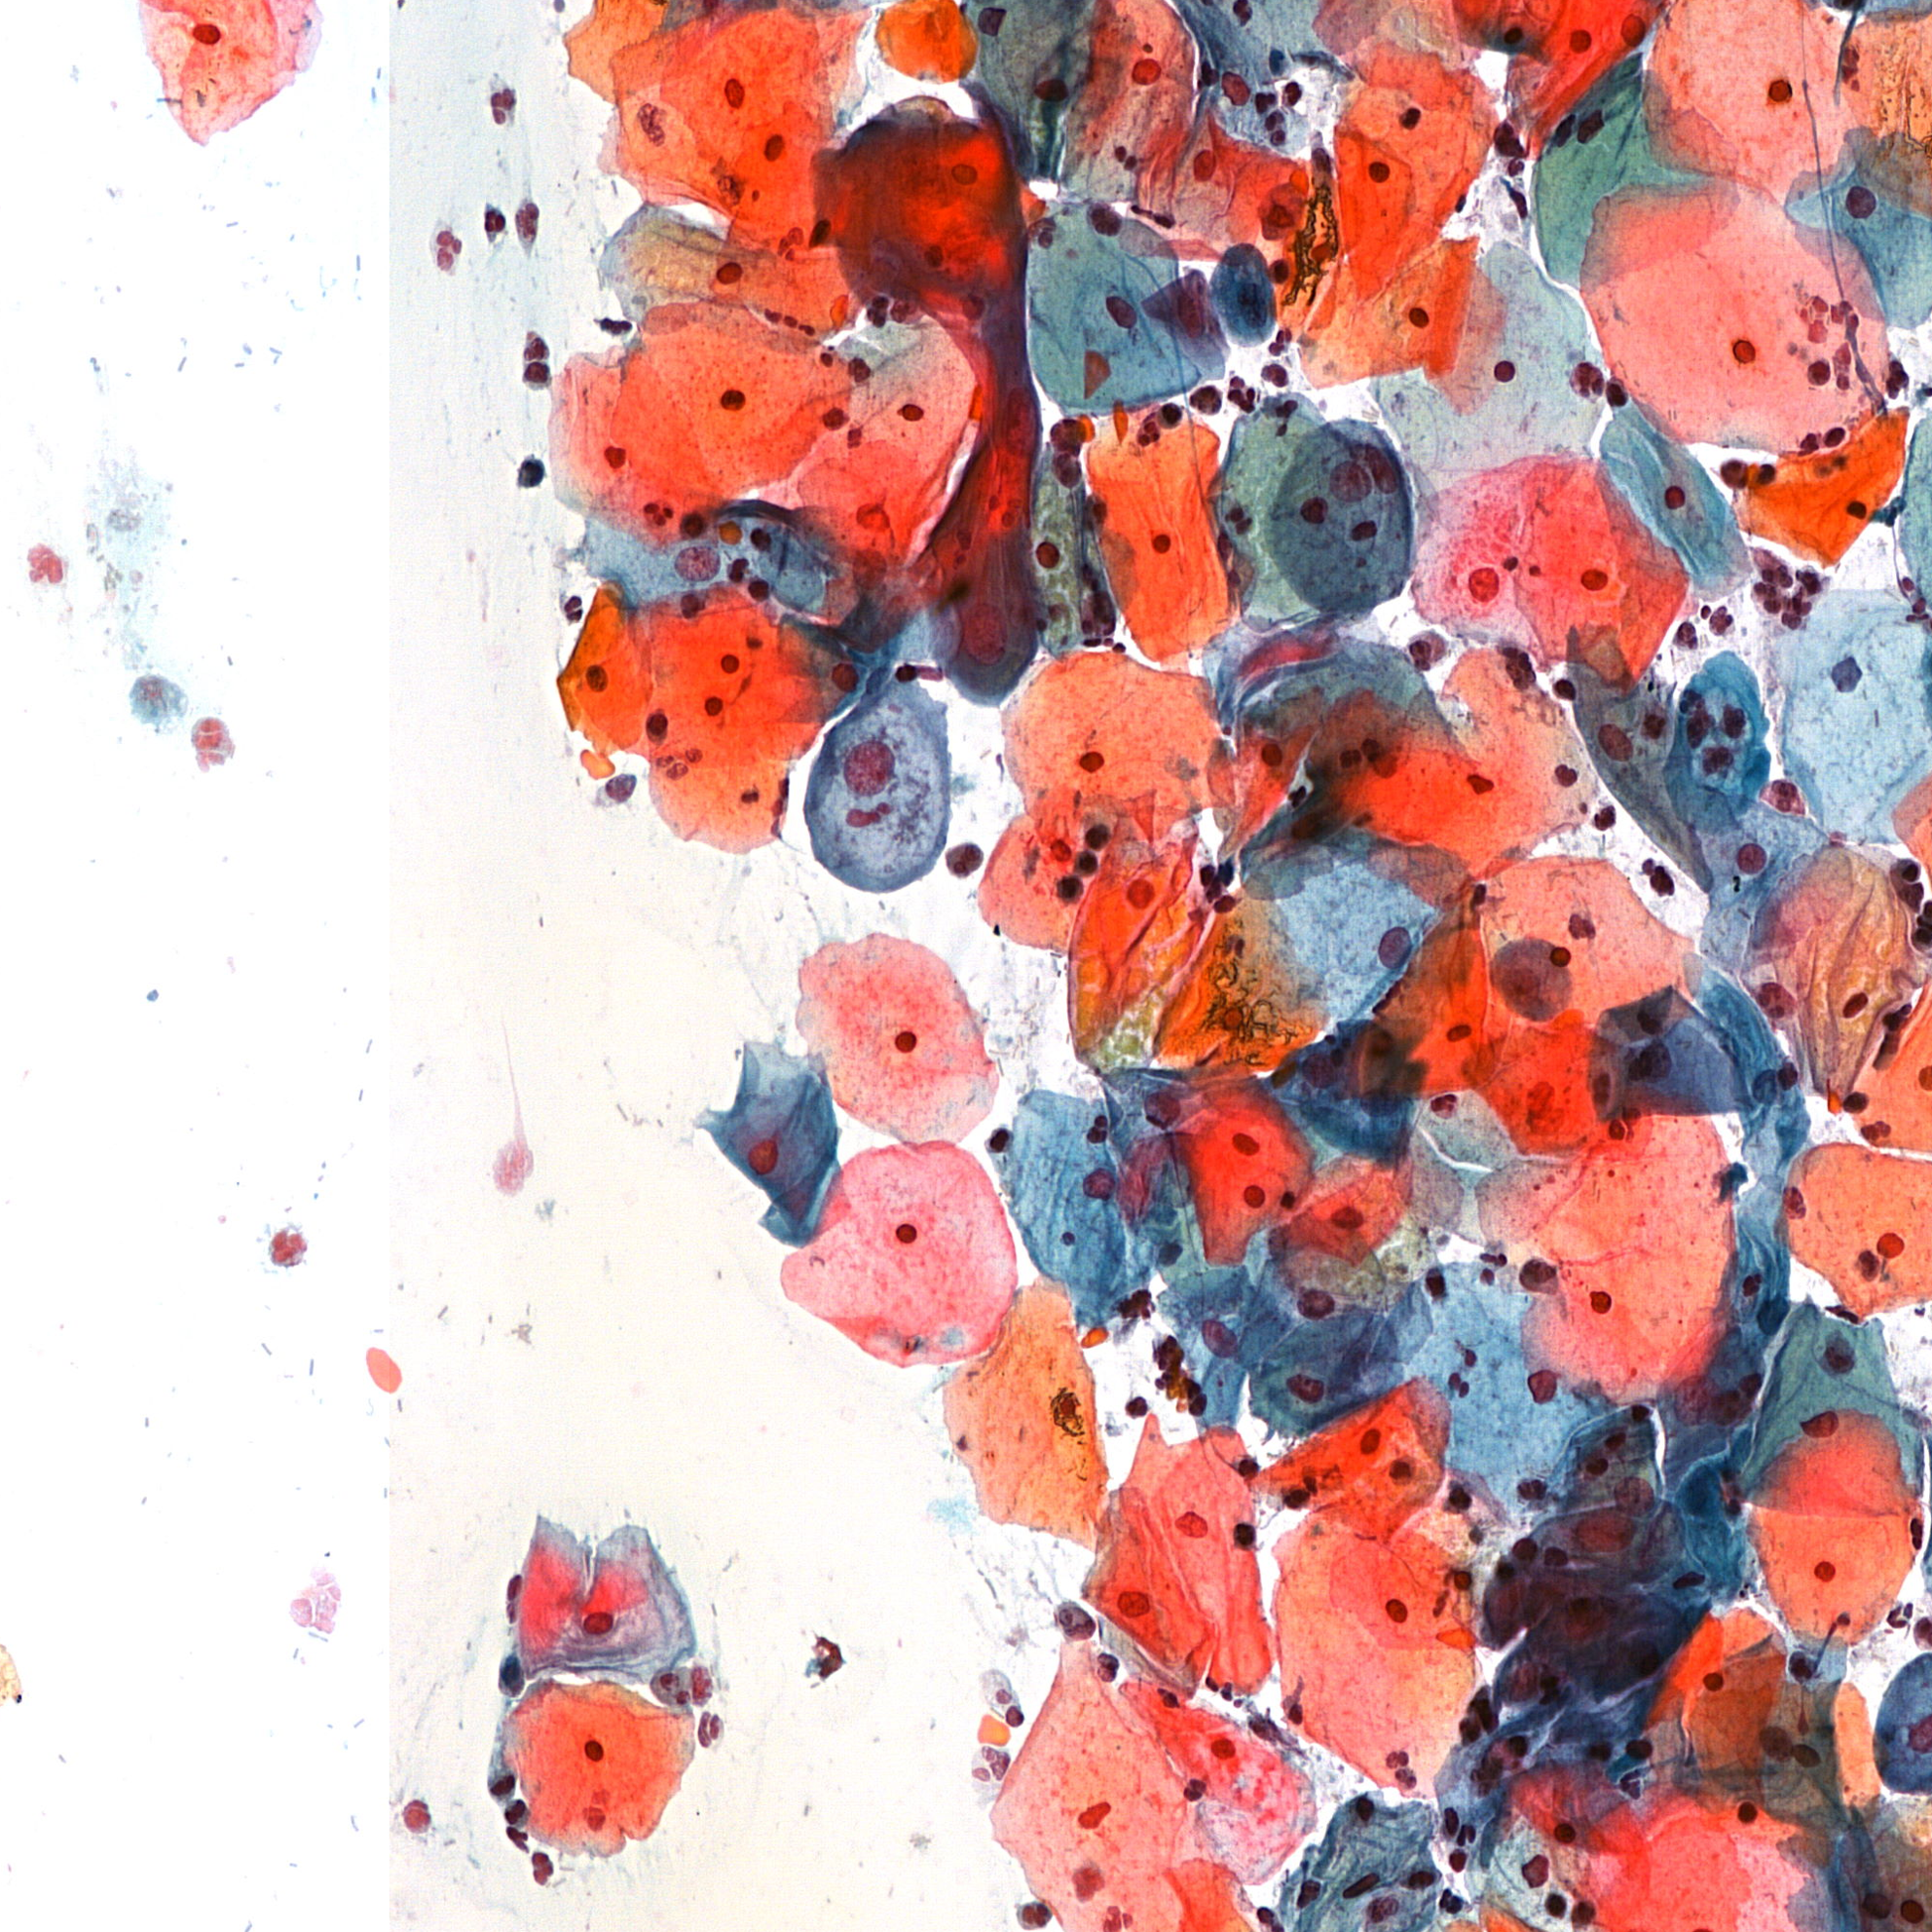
Digitized Pap smear, conventional preparation.
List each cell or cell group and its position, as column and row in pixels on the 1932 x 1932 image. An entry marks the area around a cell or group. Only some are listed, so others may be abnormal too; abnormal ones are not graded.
Epithelial cell abnormality: column 881, row 732
Normal, NILM: column 1302, row 40; column 1037, row 60; column 1624, row 184; column 1866, row 225; column 1125, row 310; column 1514, row 340; column 1674, row 509; column 1521, row 954; column 1689, row 1057; column 781, row 1147; column 605, row 1604; column 1818, row 1713; column 1360, row 1874